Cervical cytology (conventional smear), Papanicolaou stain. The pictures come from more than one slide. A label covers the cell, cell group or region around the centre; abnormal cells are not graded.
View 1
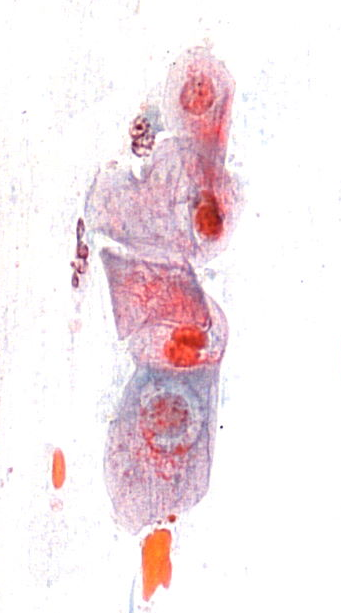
Seen here: abnormal epithelial cells.
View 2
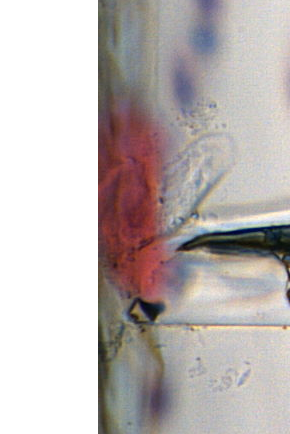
Interpretation: not interpretable.
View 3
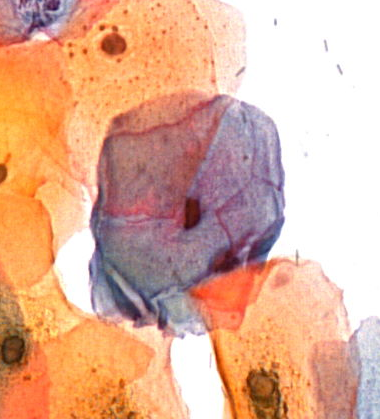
Normal cells (NILM).
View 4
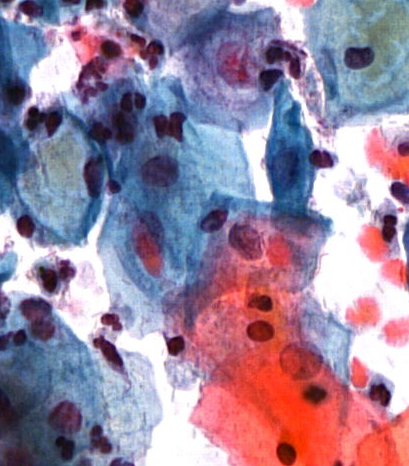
Normal cells (NILM).
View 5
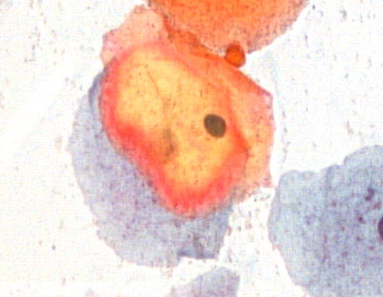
Read as normal cells (NILM).